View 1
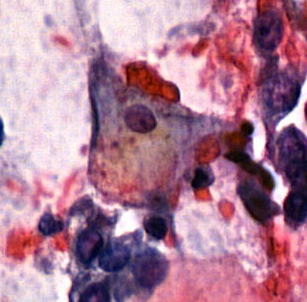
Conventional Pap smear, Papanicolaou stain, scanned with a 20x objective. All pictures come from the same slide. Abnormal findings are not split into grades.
{"screening_result": "normal cells (NILM)"}
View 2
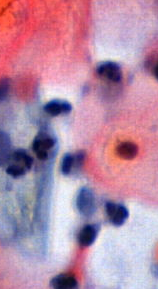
{"screening_result": "not interpretable"}
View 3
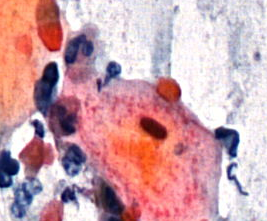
{"screening_result": "normal cells (NILM)"}